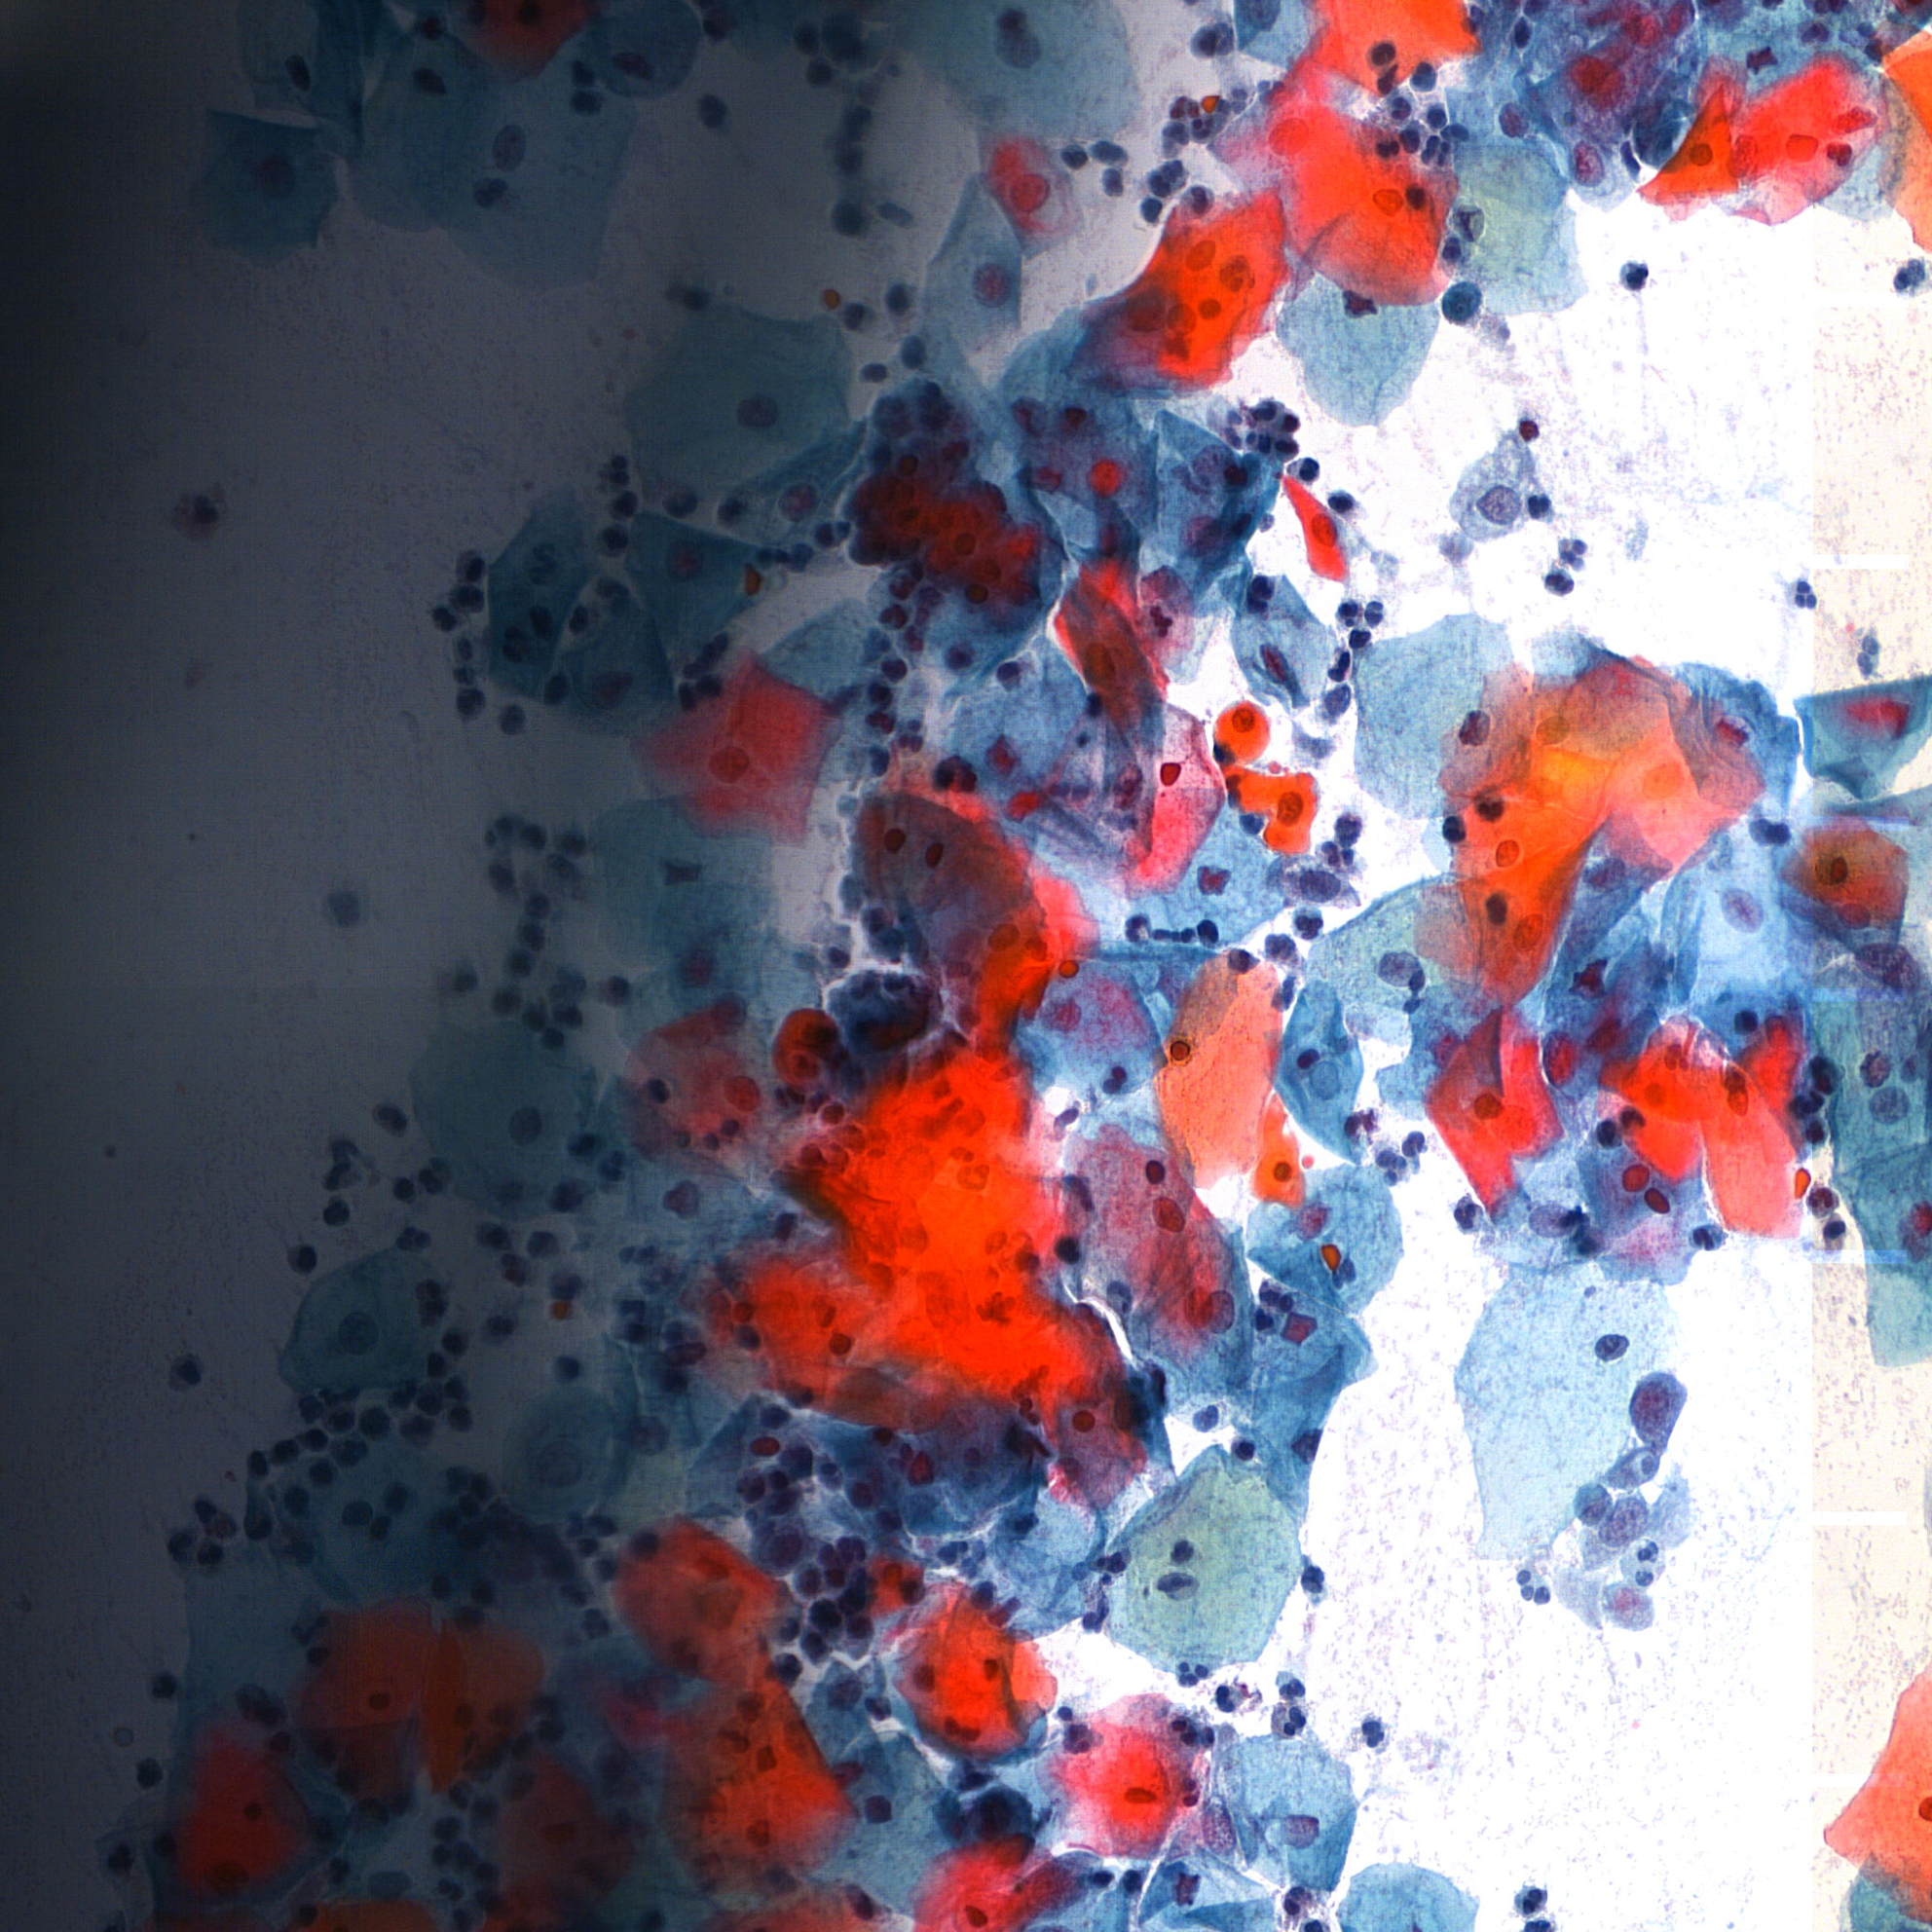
Digitized Pap smear, conventional preparation.
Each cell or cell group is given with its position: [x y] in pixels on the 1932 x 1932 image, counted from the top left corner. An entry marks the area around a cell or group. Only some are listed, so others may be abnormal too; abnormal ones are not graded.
- [1318 19]: normal, NILM
- [959 299]: normal, NILM
- [1275 644]: normal, NILM
- [1006 711]: normal, NILM
- [765 727]: normal, NILM
- [1890 1224]: normal, NILM
- [690 1392]: normal, NILM
- [973 1681]: normal, NILM